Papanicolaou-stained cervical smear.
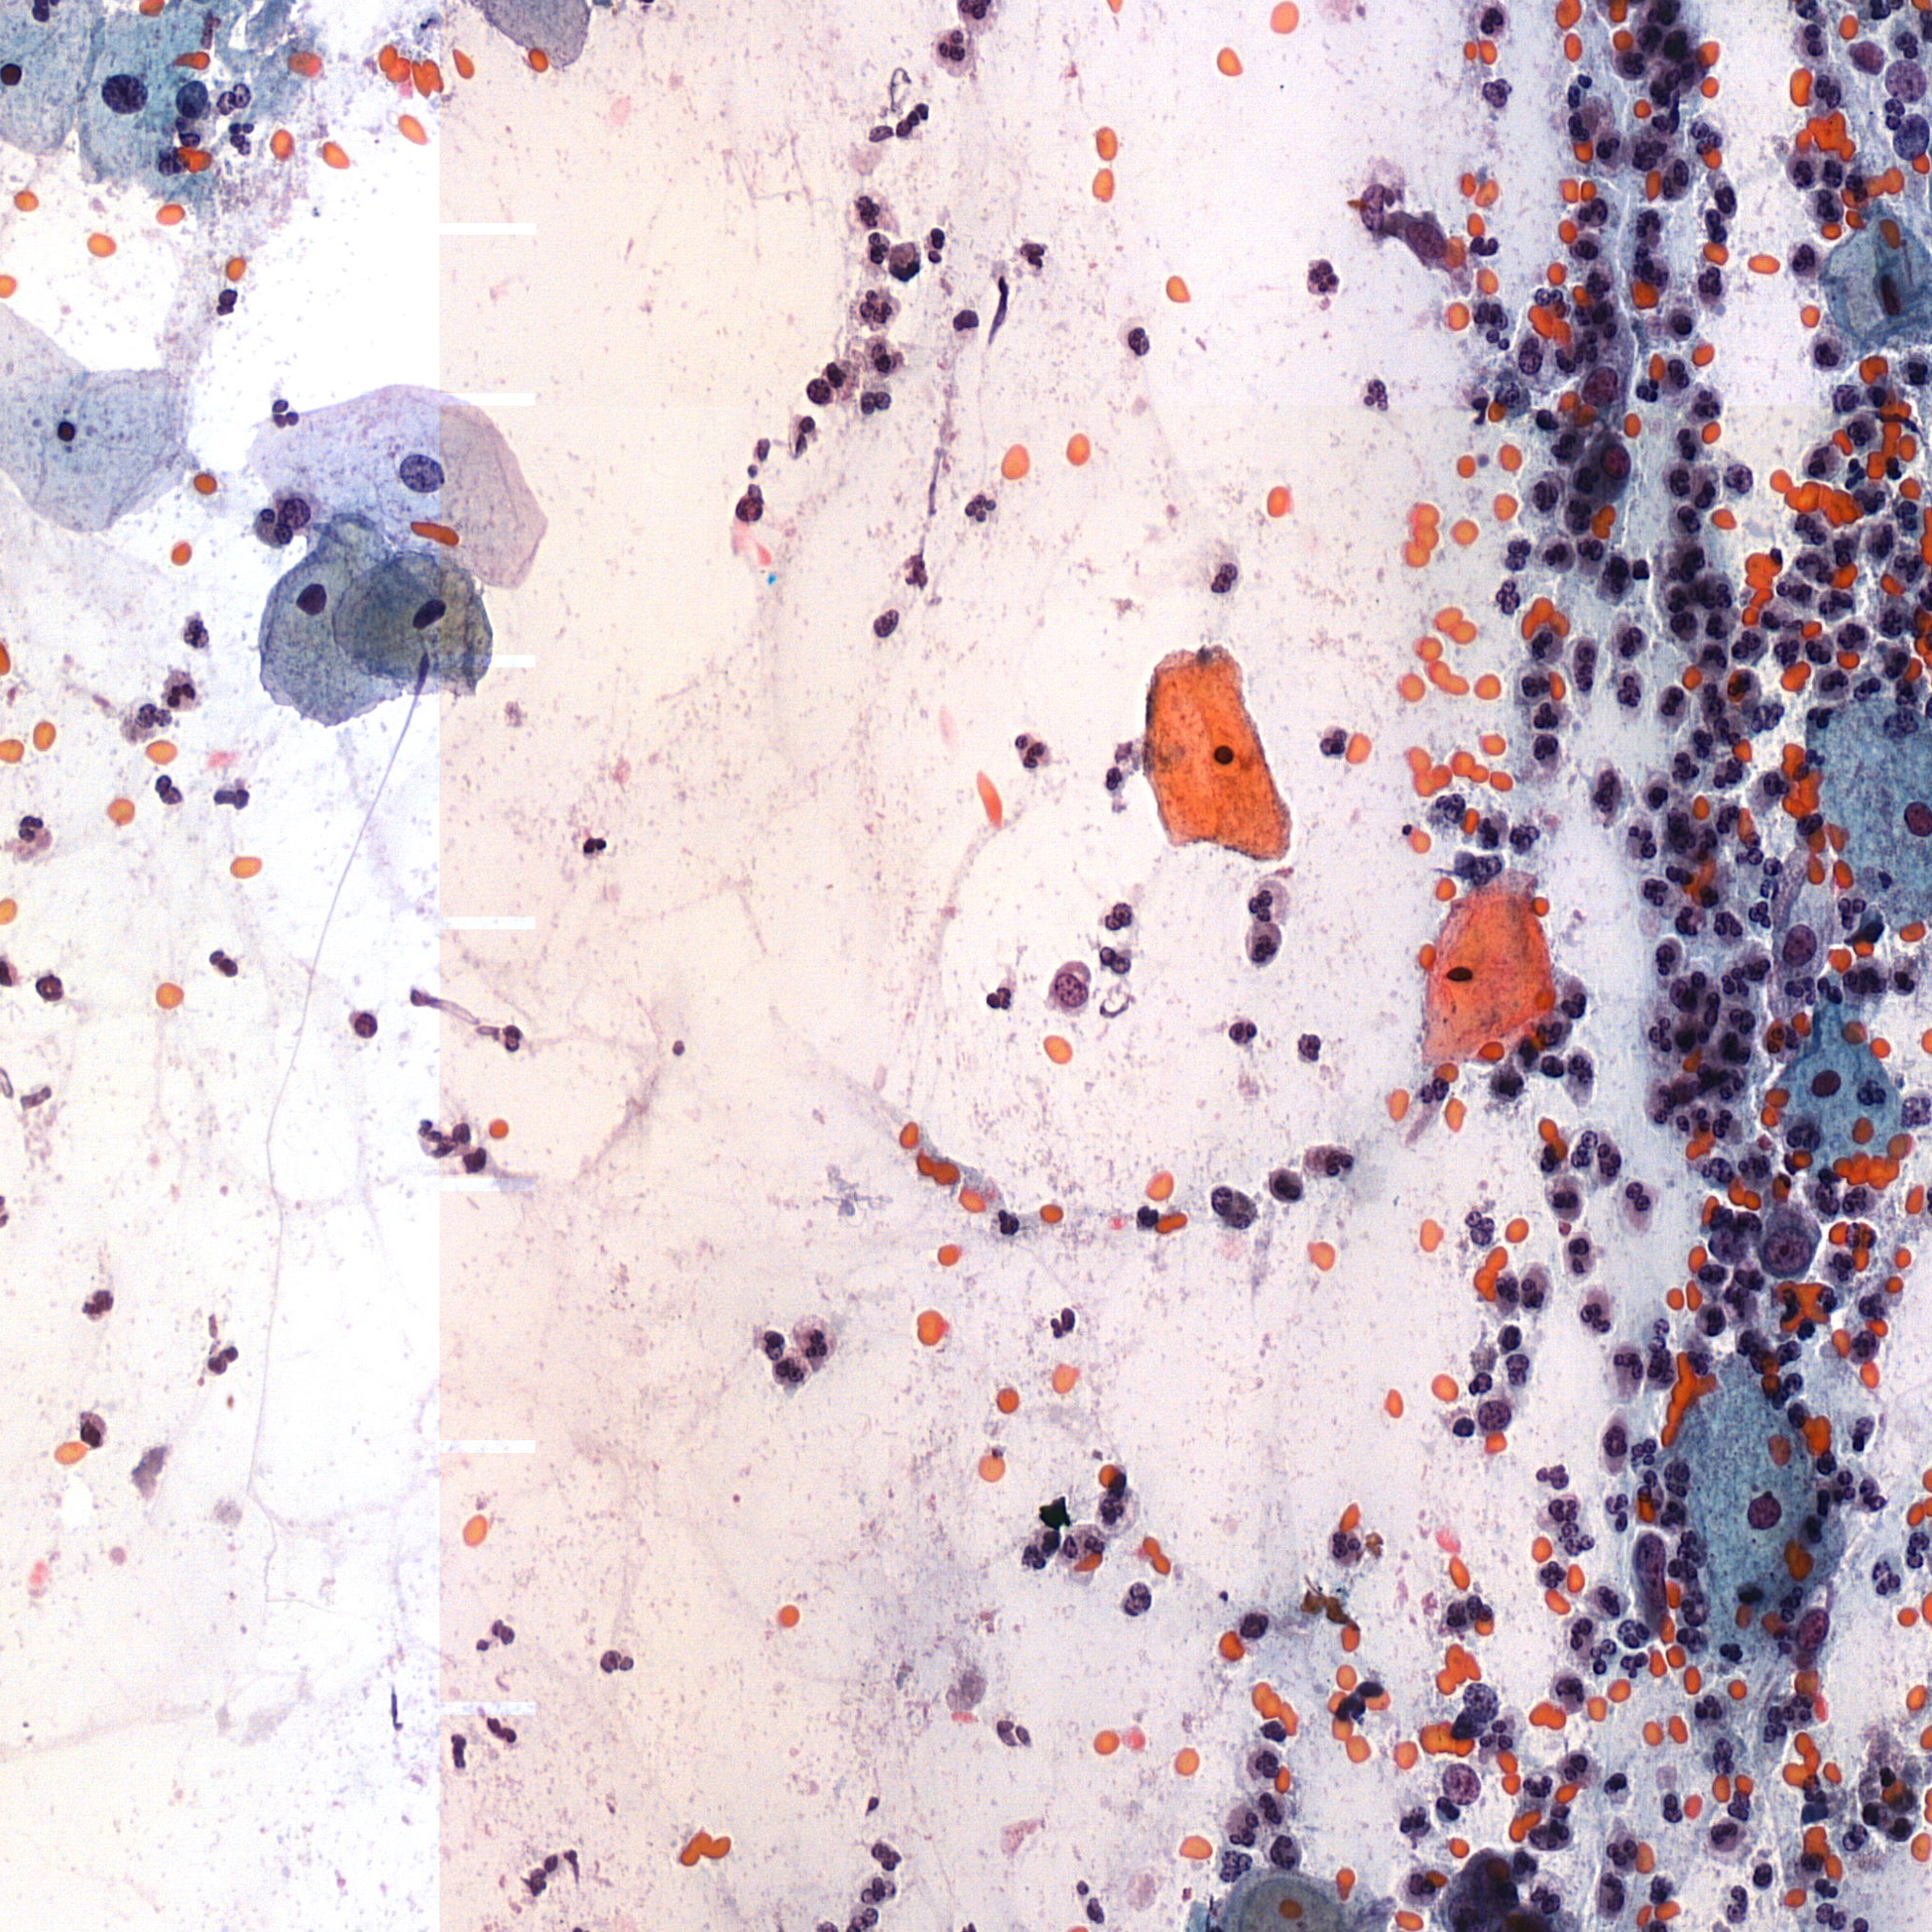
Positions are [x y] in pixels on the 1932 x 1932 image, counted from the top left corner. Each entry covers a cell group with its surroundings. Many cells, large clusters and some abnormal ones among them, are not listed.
- [542 23]: not interpretable
- [1861 289]: normal, NILM
- [366 631]: normal, NILM
- [1215 759]: normal, NILM
- [1883 841]: normal, NILM
- [1497 973]: normal, NILM
- [1744 1518]: normal, NILM